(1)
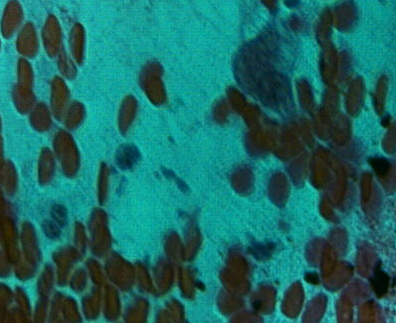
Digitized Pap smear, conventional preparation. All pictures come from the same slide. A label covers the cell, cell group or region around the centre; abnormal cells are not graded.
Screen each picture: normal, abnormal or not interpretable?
Interpretation: not interpretable.
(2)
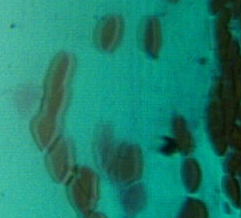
Read as not interpretable.